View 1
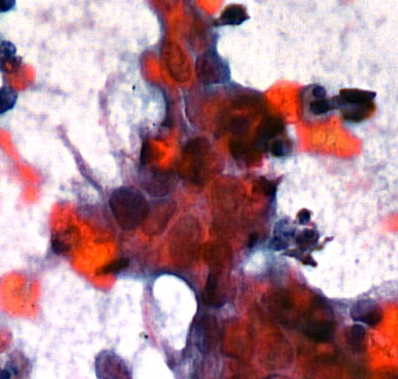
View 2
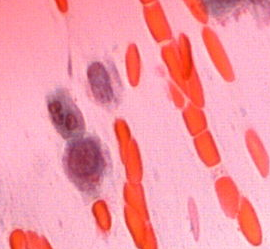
Papanicolaou-stained cervical smear.
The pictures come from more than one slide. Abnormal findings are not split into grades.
View 1: abnormal epithelial cells
View 2: not interpretable